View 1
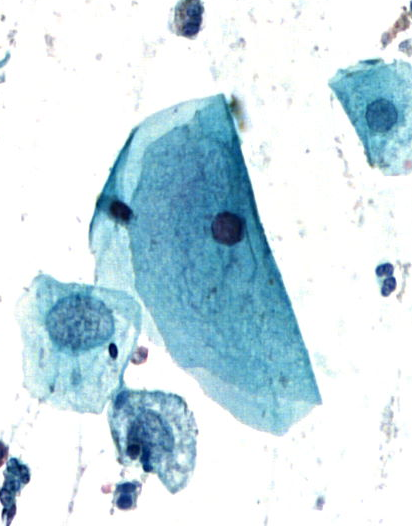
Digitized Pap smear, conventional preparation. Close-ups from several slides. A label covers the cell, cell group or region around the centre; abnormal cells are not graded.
Seen here: epithelial cell abnormality.
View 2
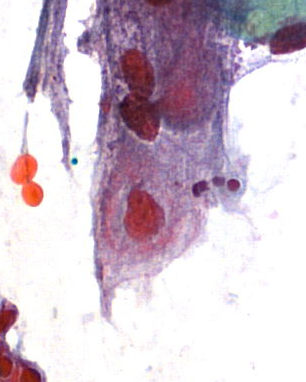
Interpretation: epithelial cell abnormality.
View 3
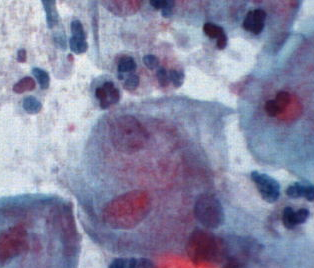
Read as epithelial cell abnormality.
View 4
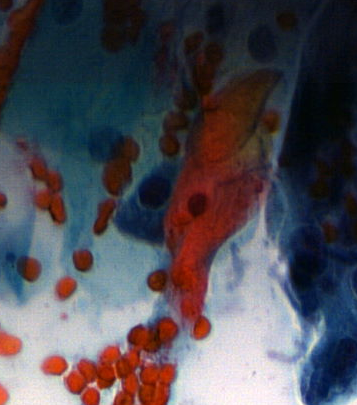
Not interpretable.
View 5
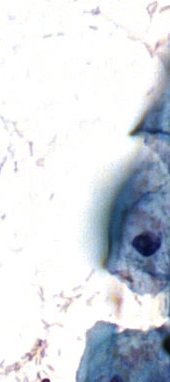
Seen here: not interpretable.